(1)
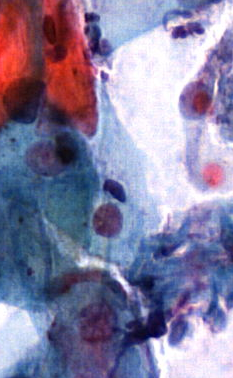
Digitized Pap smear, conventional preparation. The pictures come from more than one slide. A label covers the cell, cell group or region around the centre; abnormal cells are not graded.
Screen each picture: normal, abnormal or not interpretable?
Read as negative for intraepithelial lesion or malignancy (NILM).
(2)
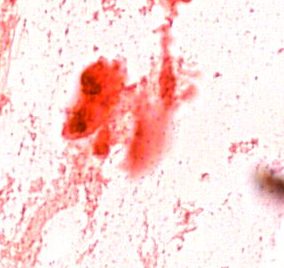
Seen here: not suitable for evaluation.
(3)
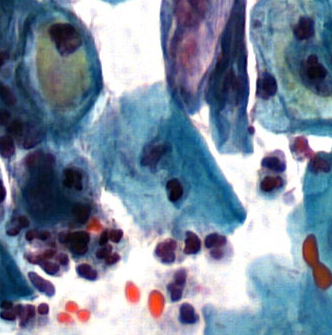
Read as negative for intraepithelial lesion or malignancy (NILM).
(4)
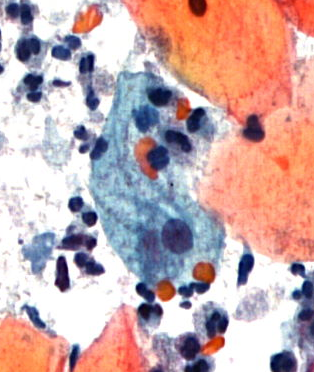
Seen here: negative for intraepithelial lesion or malignancy (NILM).
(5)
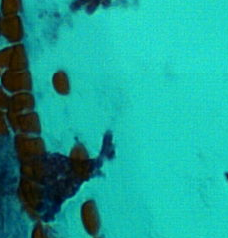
Not suitable for evaluation.